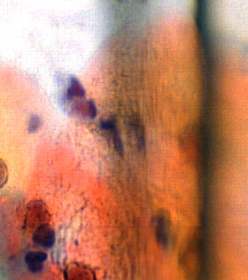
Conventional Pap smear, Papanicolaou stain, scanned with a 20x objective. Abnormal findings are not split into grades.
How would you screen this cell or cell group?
Read as not interpretable.